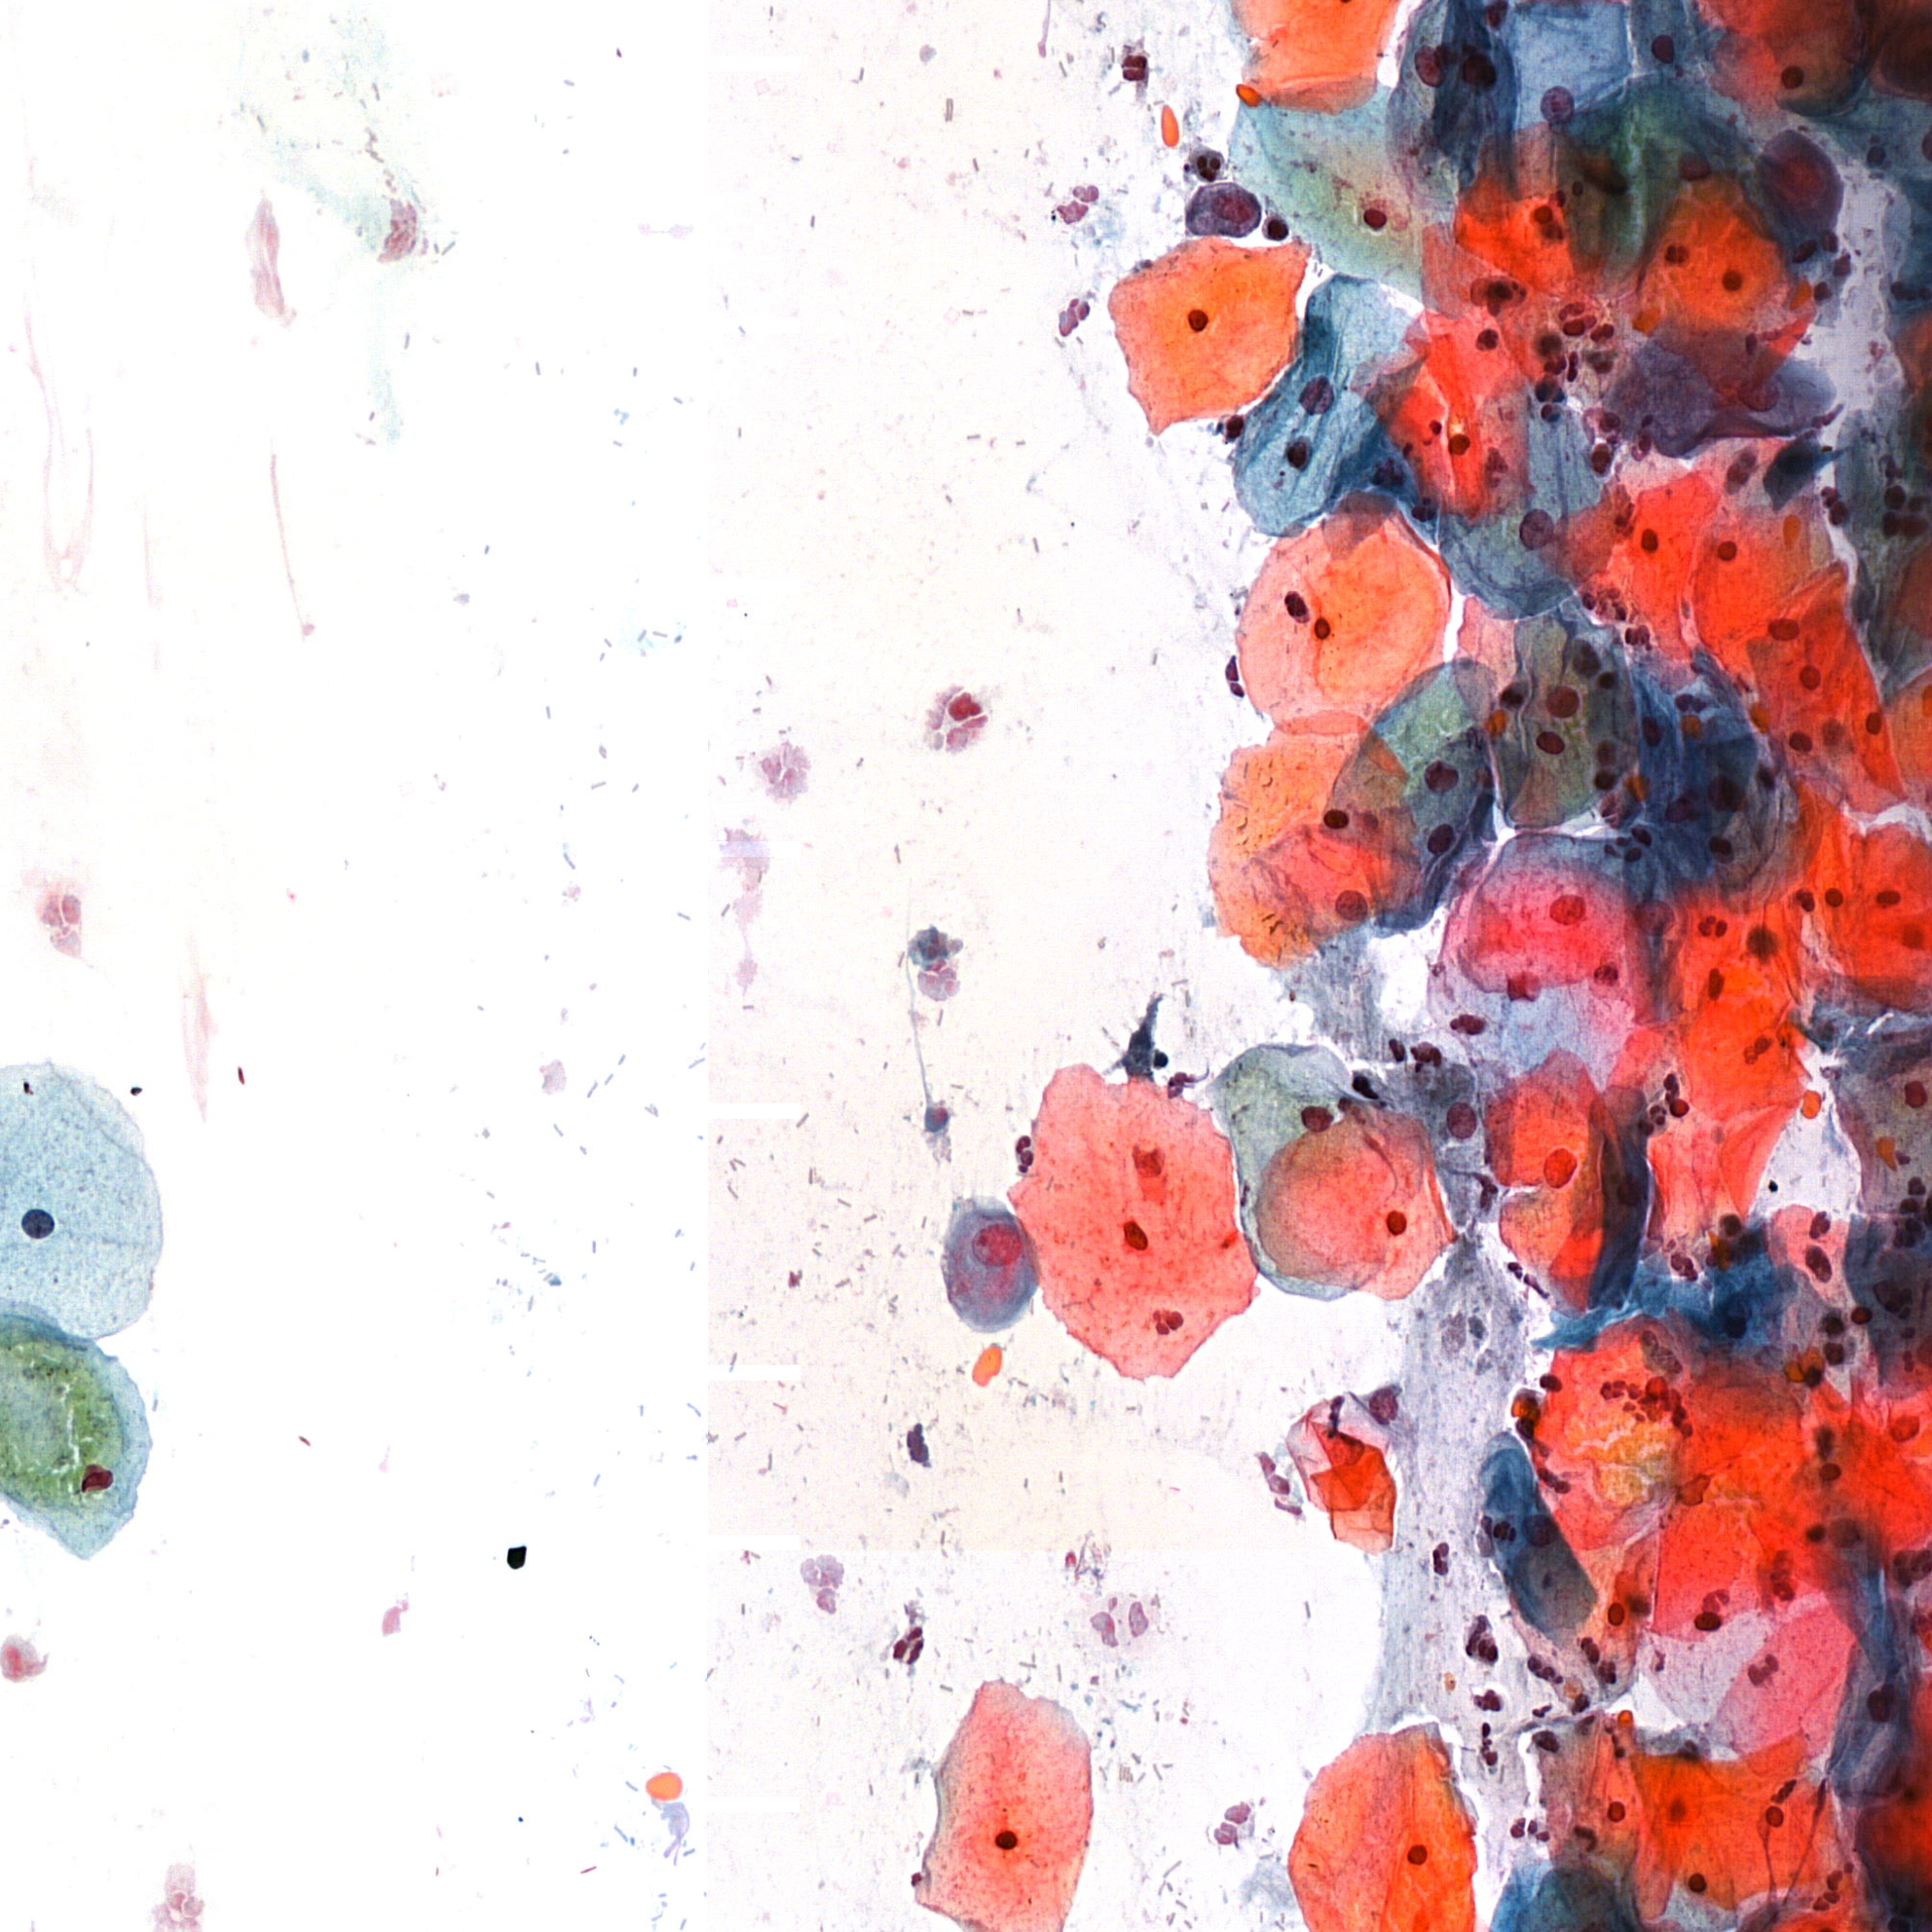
Digitized Pap smear, conventional preparation.
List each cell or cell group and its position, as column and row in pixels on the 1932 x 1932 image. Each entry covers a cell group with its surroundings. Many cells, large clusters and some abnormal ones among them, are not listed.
Normal cells (NILM) at column 1331, row 410
Normal cells (NILM) at column 1539, row 500
Abnormal epithelial cells at column 994, row 1267
Normal cells (NILM) at column 91, row 1313